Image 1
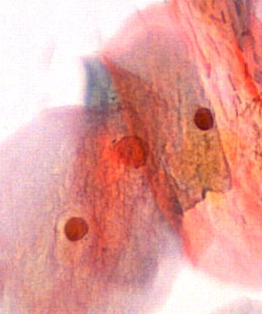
Papanicolaou-stained cervical smear.
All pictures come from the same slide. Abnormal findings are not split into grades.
Screening result: normal, NILM
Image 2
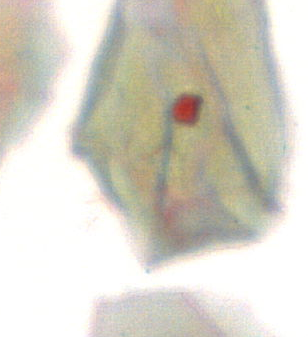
Screening result: normal, NILM
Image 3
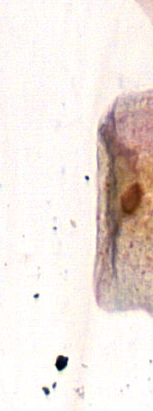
Screening result: normal, NILM
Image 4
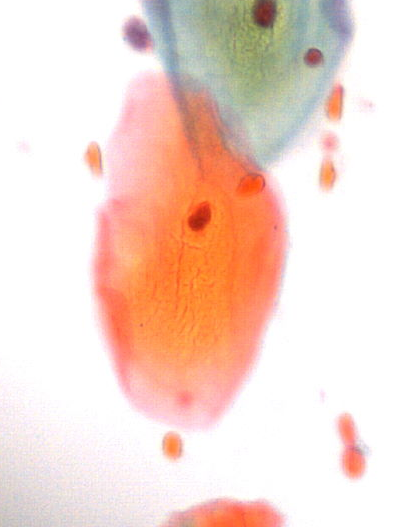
Screening result: normal, NILM
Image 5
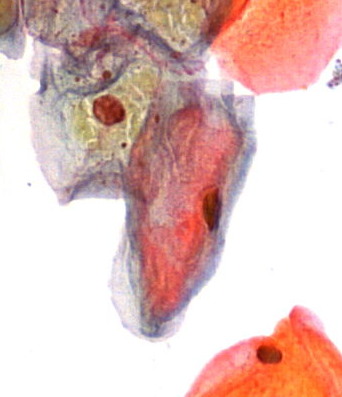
Screening result: normal, NILM
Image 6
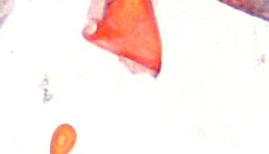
Screening result: unsuitable for assessment
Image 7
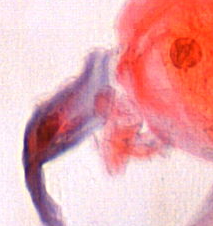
Screening result: normal, NILM
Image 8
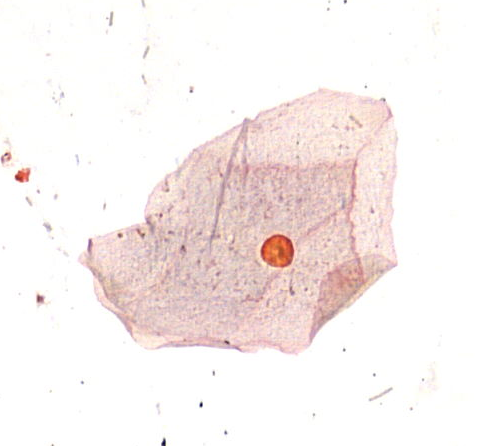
Screening result: normal, NILM